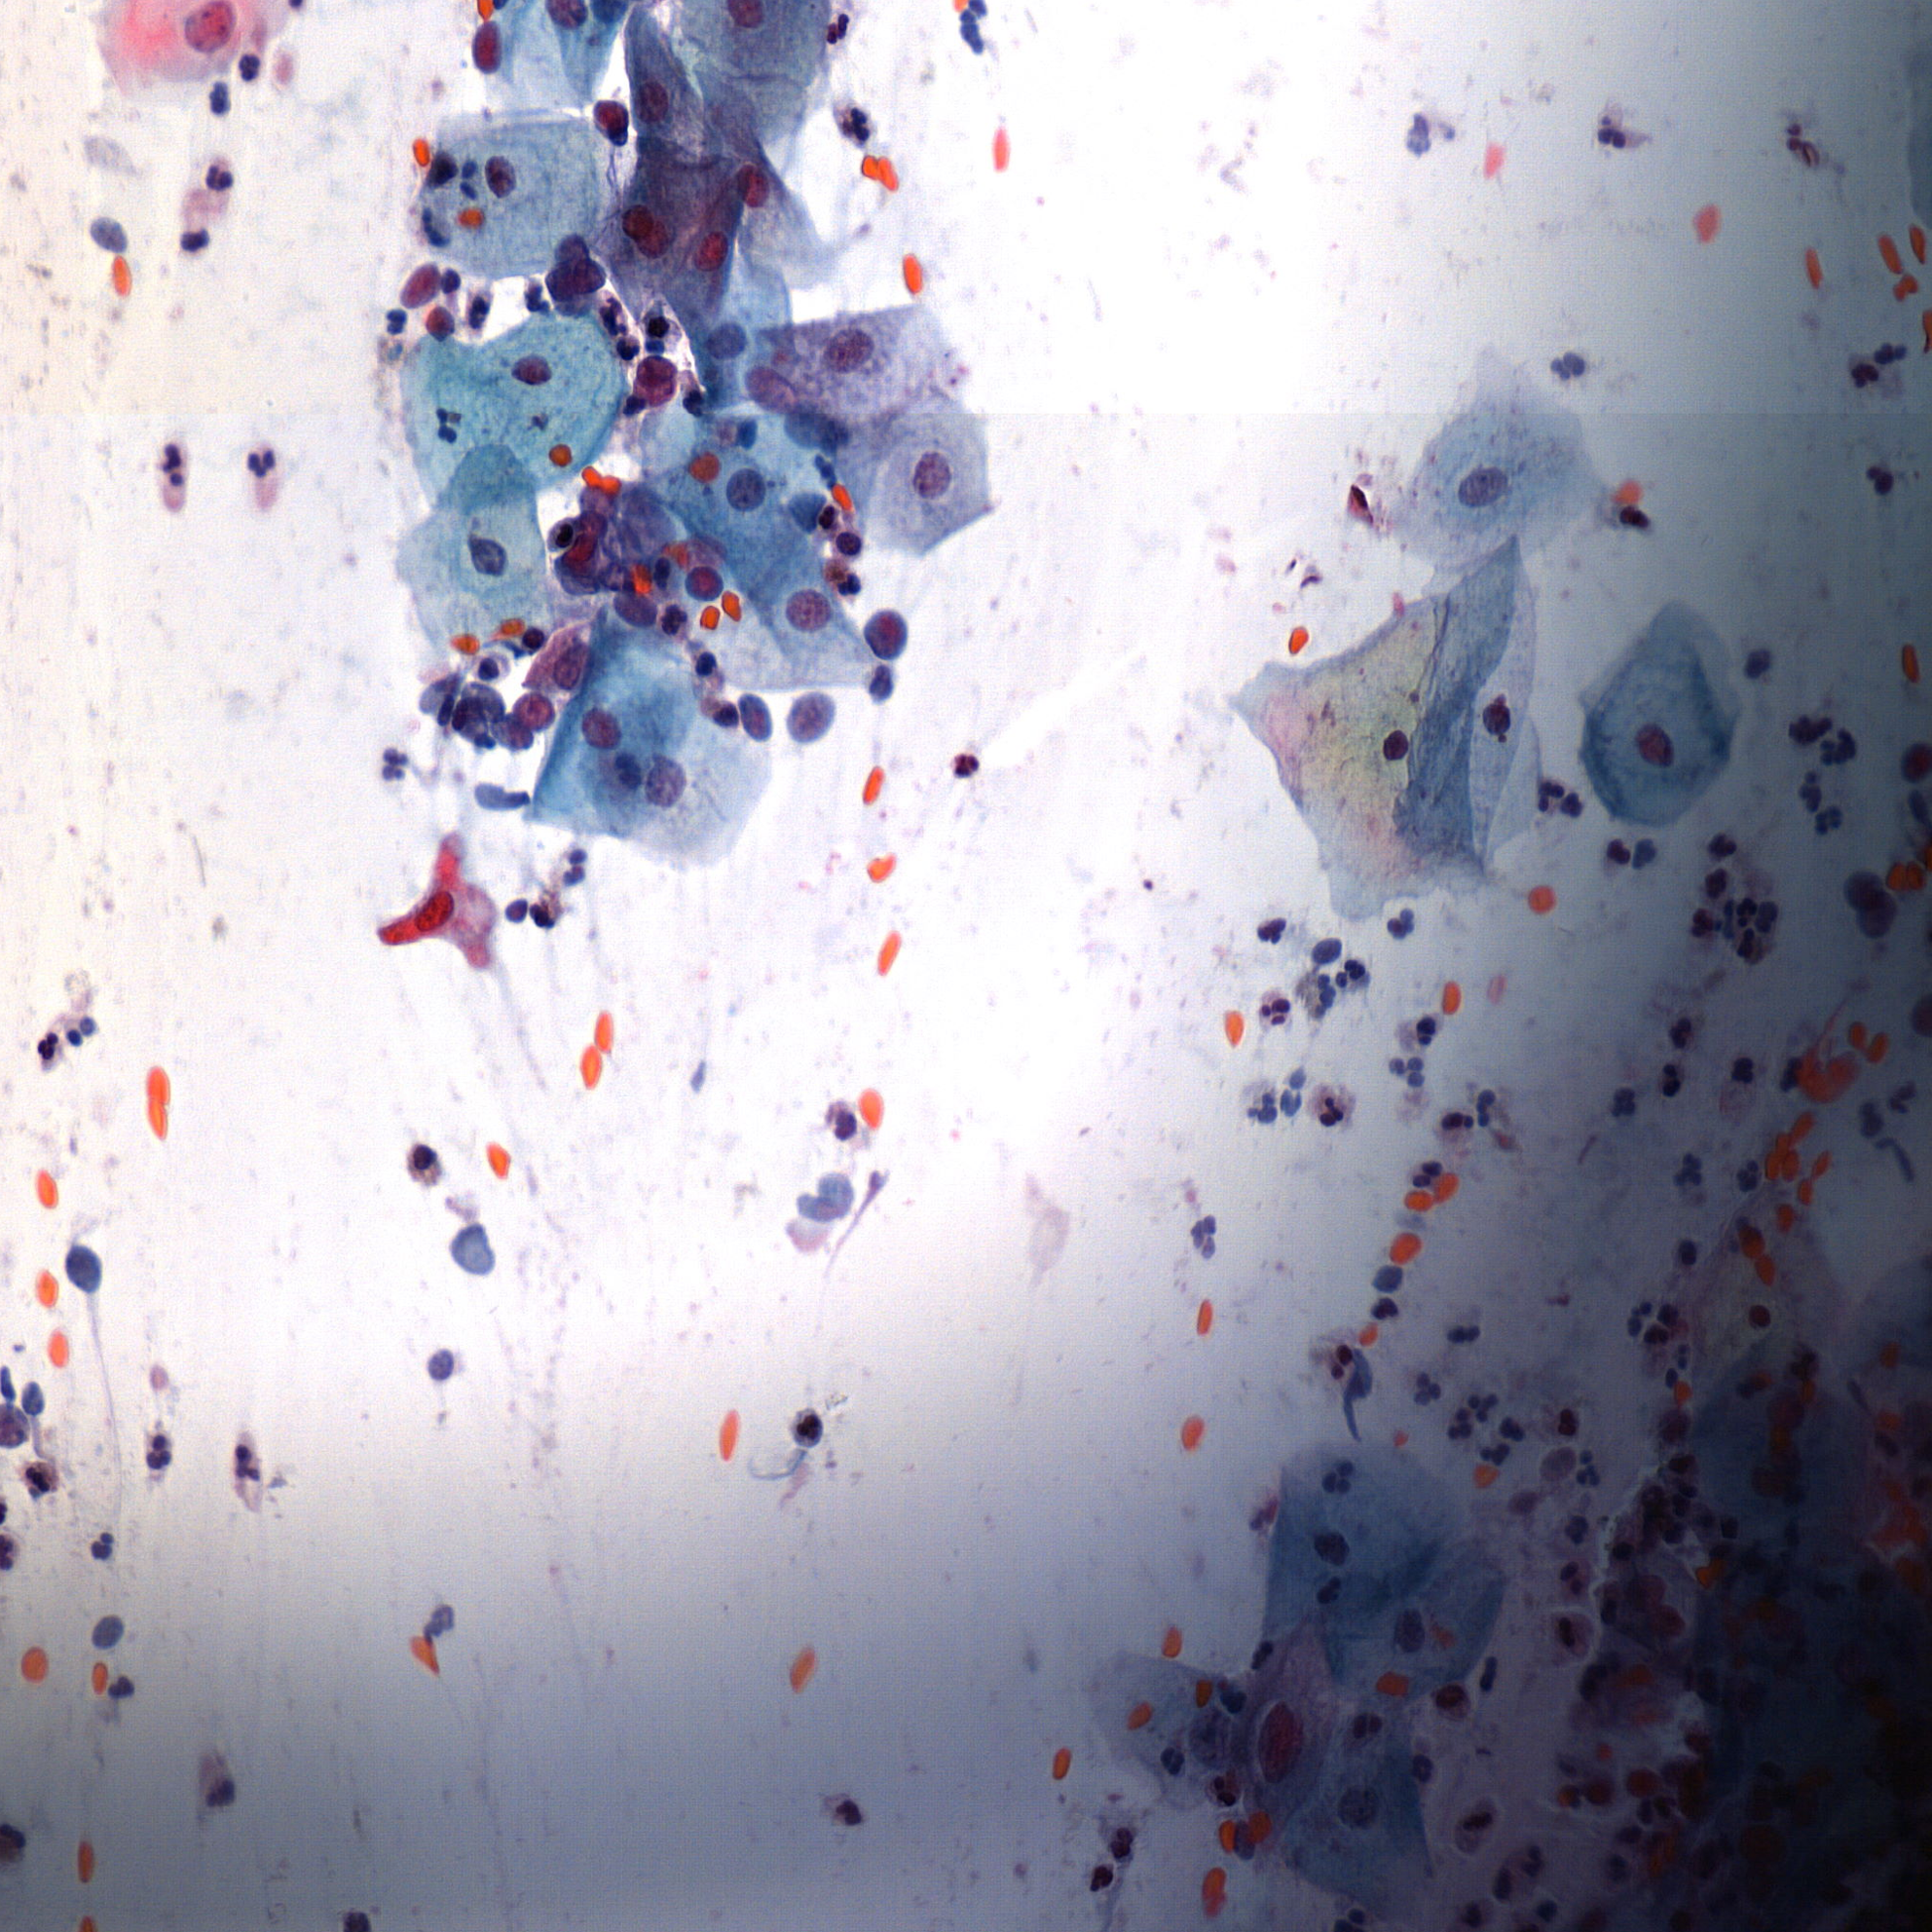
Cervical cytology (conventional smear), Papanicolaou stain.
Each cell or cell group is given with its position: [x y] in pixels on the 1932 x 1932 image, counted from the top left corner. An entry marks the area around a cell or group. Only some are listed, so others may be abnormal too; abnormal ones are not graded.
No epithelial abnormality (NILM) at [195 34]
No epithelial abnormality (NILM) at [898 468]
No epithelial abnormality (NILM) at [1656 715]
No epithelial abnormality (NILM) at [1300 731]